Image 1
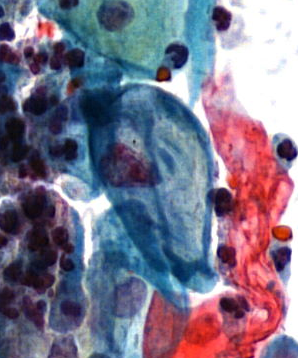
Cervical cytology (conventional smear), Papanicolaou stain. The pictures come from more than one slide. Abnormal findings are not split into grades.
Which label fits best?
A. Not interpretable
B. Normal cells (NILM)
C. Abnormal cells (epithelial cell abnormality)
C. Abnormal cells (epithelial cell abnormality)
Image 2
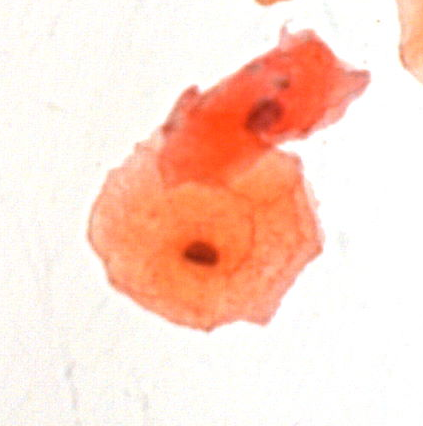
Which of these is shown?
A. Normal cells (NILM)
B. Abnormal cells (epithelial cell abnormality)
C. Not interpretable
A. Normal cells (NILM)
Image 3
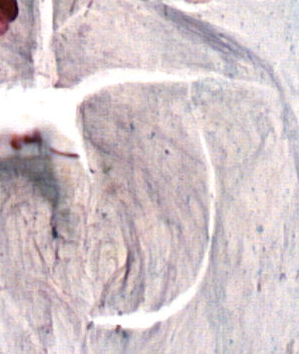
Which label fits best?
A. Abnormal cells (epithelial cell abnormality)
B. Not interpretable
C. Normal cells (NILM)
B. Not interpretable